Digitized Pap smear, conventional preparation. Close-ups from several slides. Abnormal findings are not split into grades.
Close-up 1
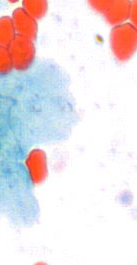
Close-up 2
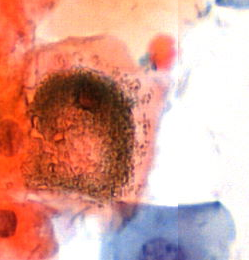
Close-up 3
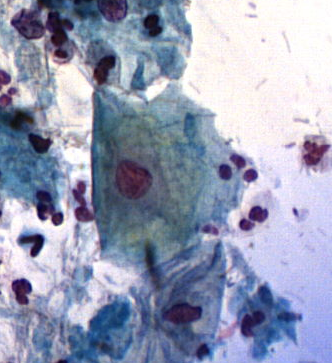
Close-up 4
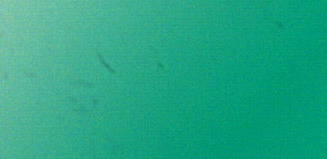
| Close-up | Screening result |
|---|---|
| 1 | not suitable for evaluation |
| 2 | not suitable for evaluation |
| 3 | normal cells (NILM) |
| 4 | not suitable for evaluation |